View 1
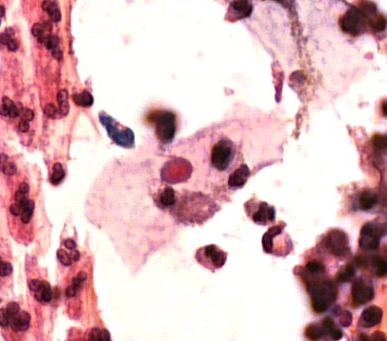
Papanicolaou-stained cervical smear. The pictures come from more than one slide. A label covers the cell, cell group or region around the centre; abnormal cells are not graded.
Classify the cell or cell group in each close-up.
Interpretation: normal cells (NILM).
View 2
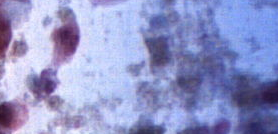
Read as not suitable for evaluation.
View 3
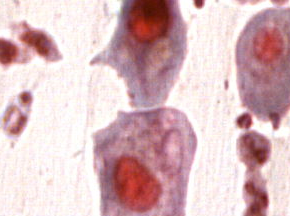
Read as epithelial cell abnormality.
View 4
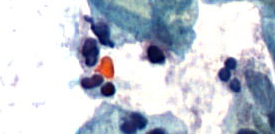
Not suitable for evaluation.
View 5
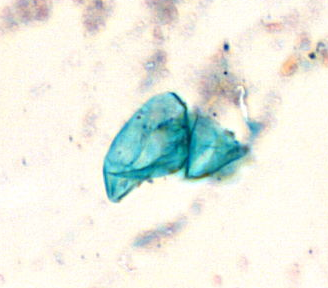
Interpretation: not suitable for evaluation.
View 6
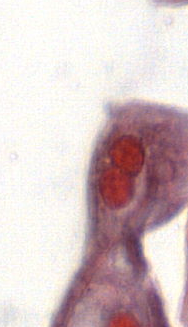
Classified as epithelial cell abnormality.
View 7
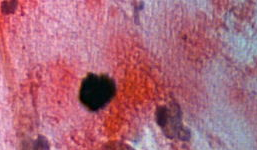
Read as not suitable for evaluation.
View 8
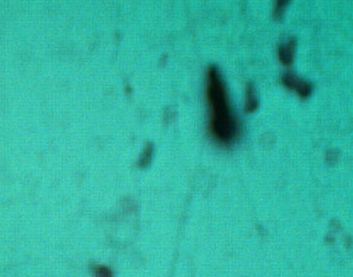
Seen here: not suitable for evaluation.